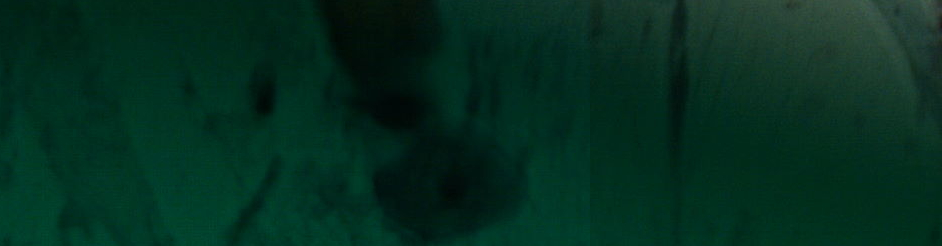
Papanicolaou-stained cervical smear.
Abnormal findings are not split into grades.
Screening result: not suitable for evaluation